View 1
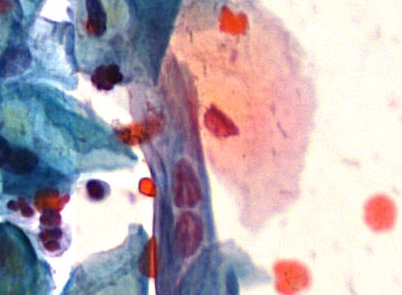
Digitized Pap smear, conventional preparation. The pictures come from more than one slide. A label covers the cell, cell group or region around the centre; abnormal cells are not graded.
Interpretation: normal, NILM.
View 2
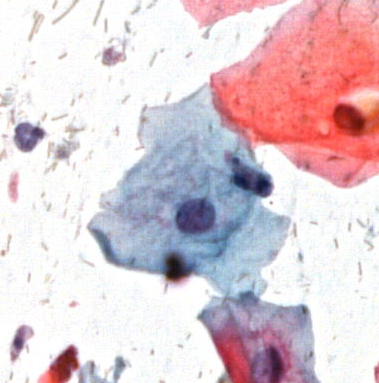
Classified as normal, NILM.
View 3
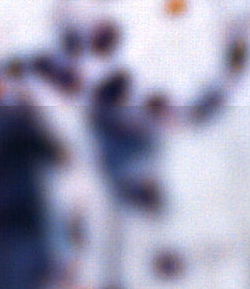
Read as not suitable for evaluation.
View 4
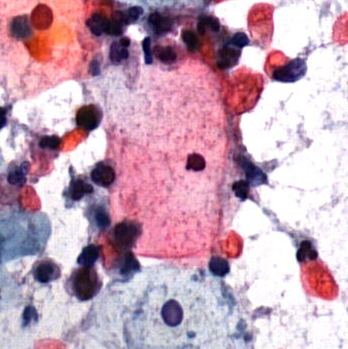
Read as normal, NILM.
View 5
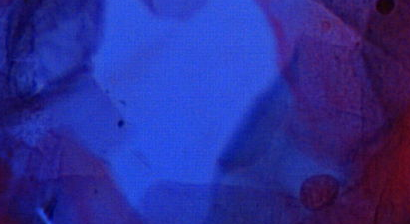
Classified as not suitable for evaluation.
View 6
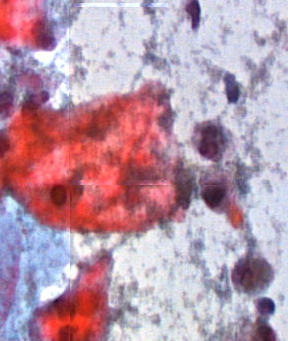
Interpretation: not suitable for evaluation.
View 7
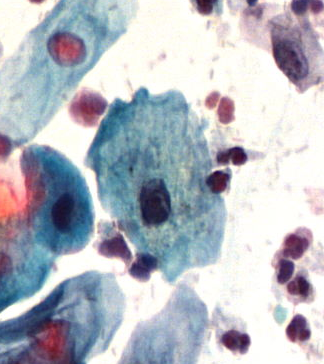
Abnormal cells (epithelial cell abnormality).
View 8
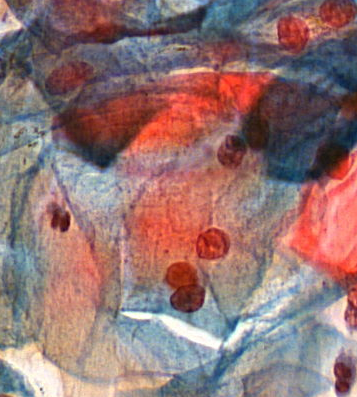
Classified as normal, NILM.